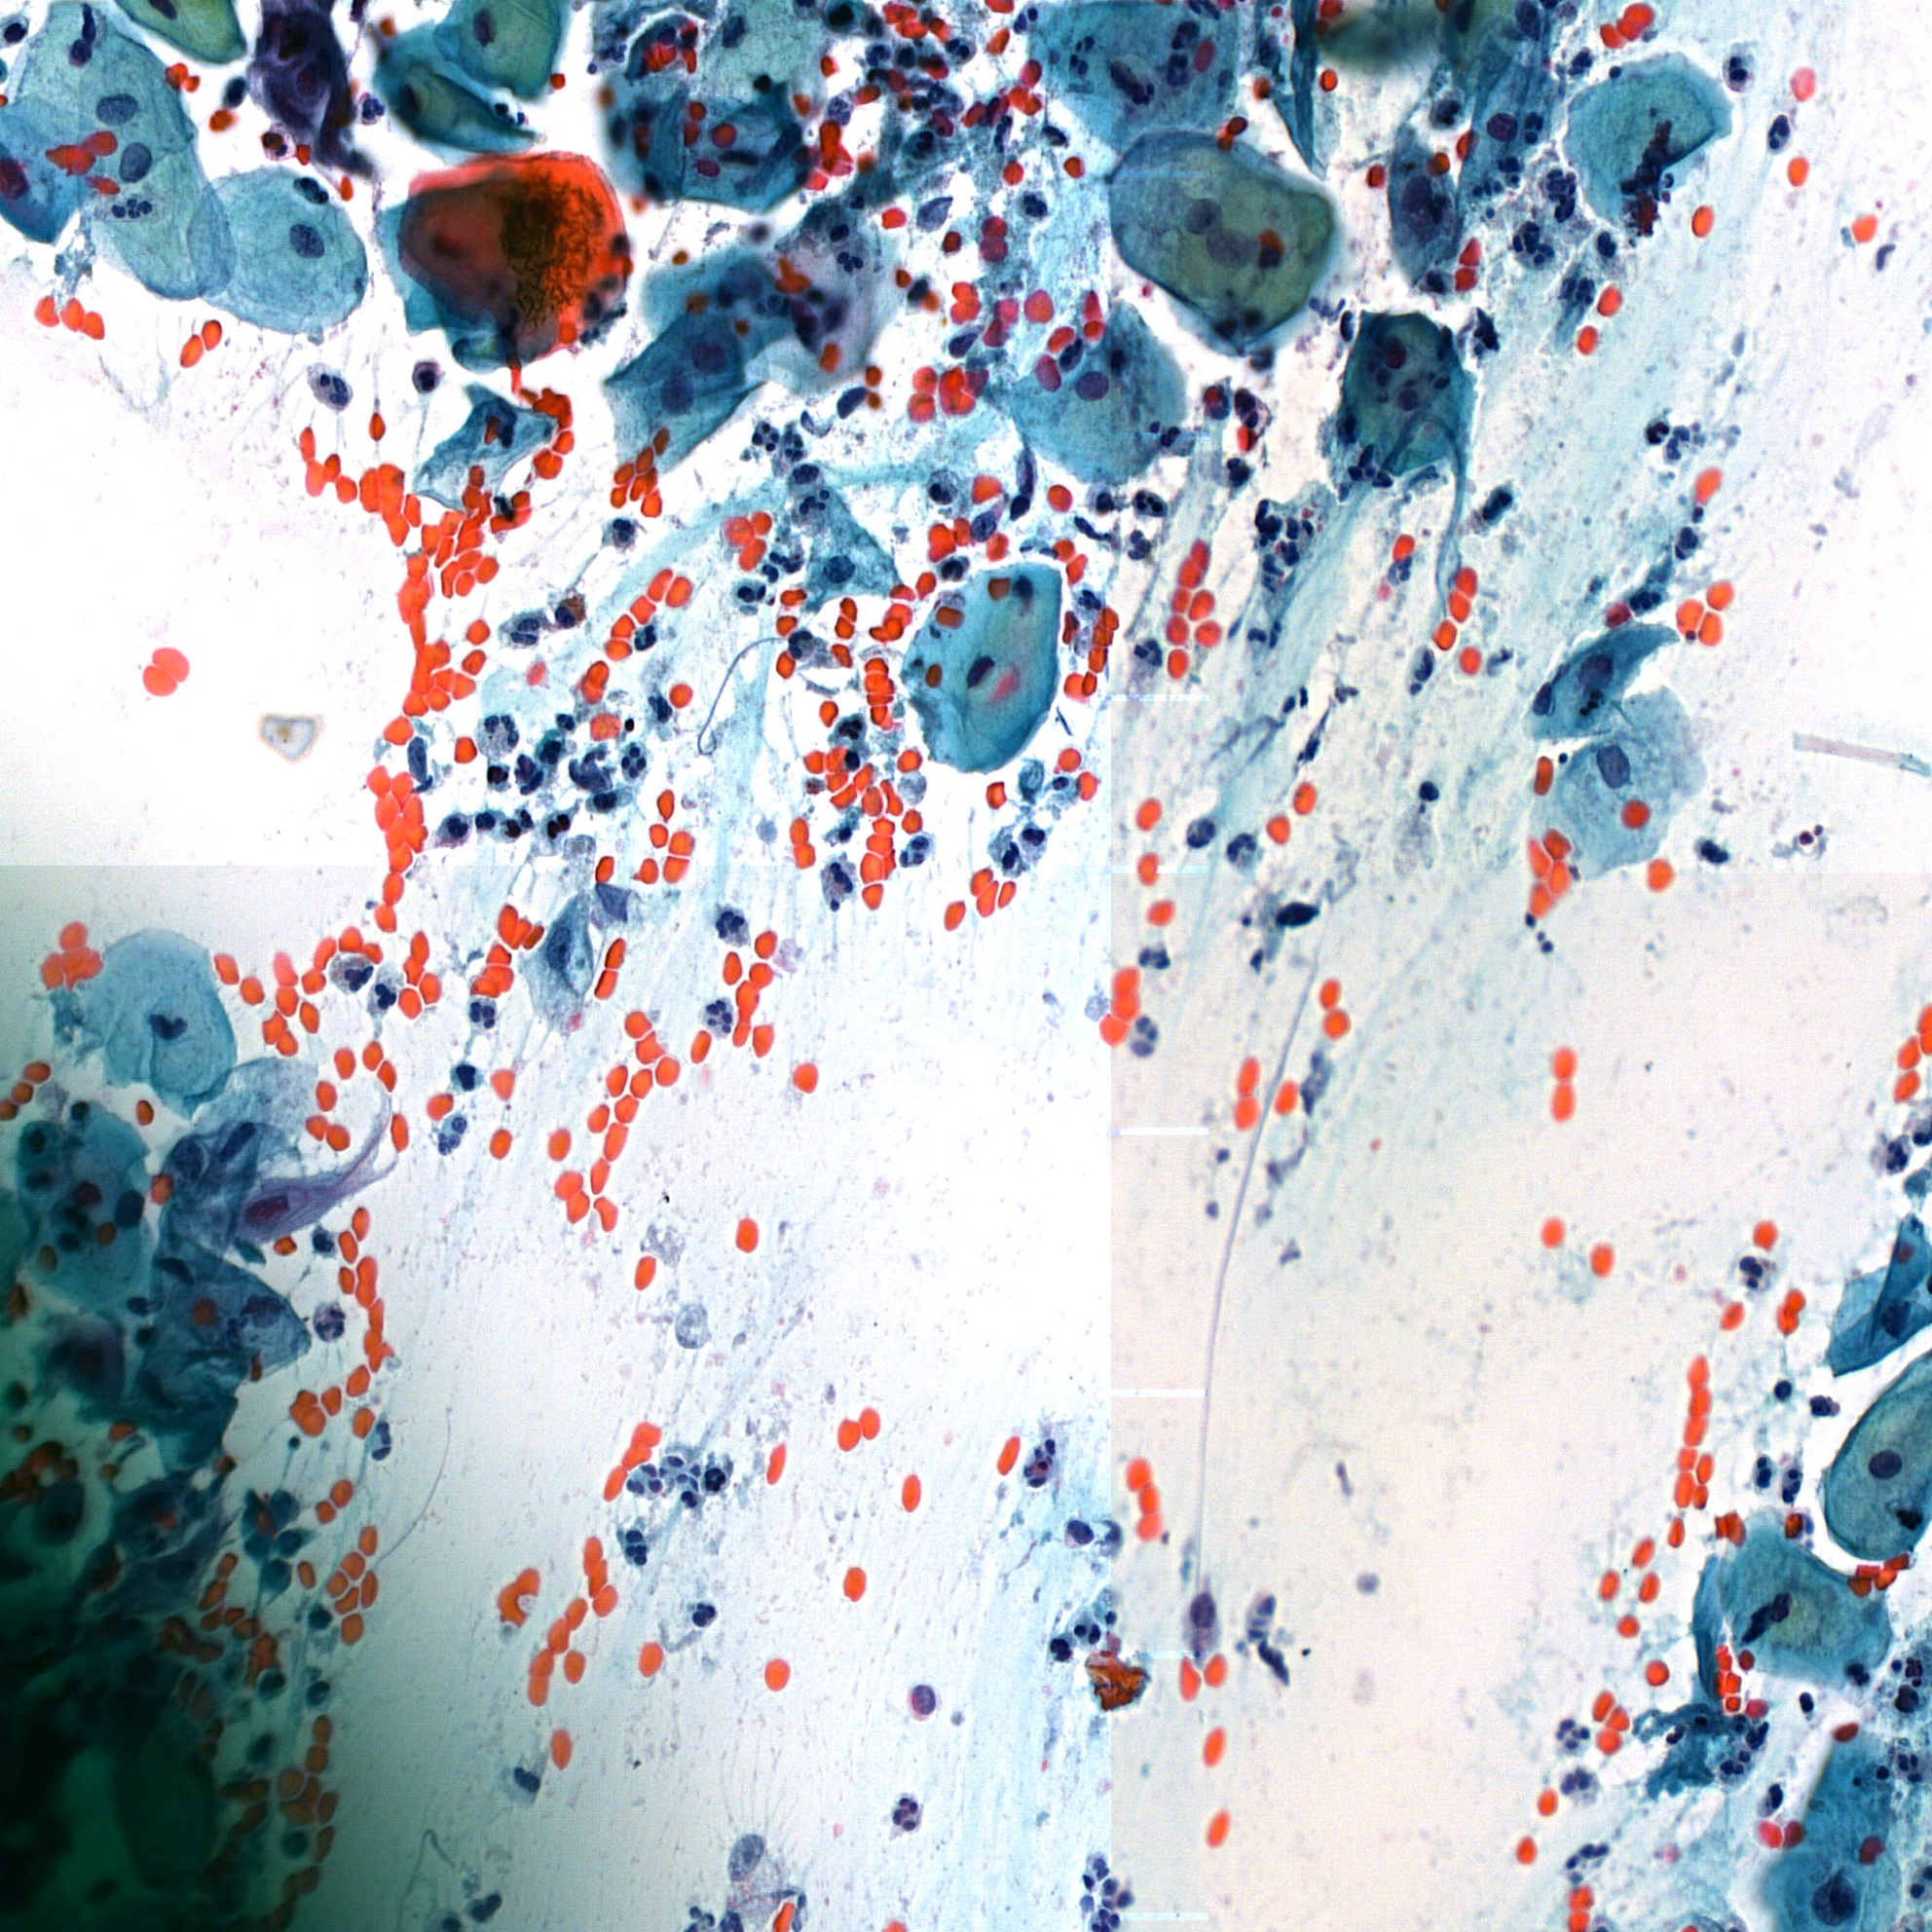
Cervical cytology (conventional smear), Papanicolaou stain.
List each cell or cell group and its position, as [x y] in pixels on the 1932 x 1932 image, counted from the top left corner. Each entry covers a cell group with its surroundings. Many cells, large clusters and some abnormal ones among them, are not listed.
- [188 26]: normal, NILM
- [469 83]: normal, NILM
- [737 135]: normal, NILM
- [1641 145]: normal, NILM
- [516 259]: normal, NILM
- [1091 416]: normal, NILM
- [797 541]: normal, NILM
- [864 568]: normal, NILM
- [985 671]: normal, NILM
- [1615 766]: normal, NILM
- [575 961]: normal, NILM
- [66 1195]: normal, NILM
- [1876 1290]: normal, NILM
- [1878 1468]: normal, NILM
- [1764 1613]: normal, NILM
- [1841 1818]: abnormal epithelial cells